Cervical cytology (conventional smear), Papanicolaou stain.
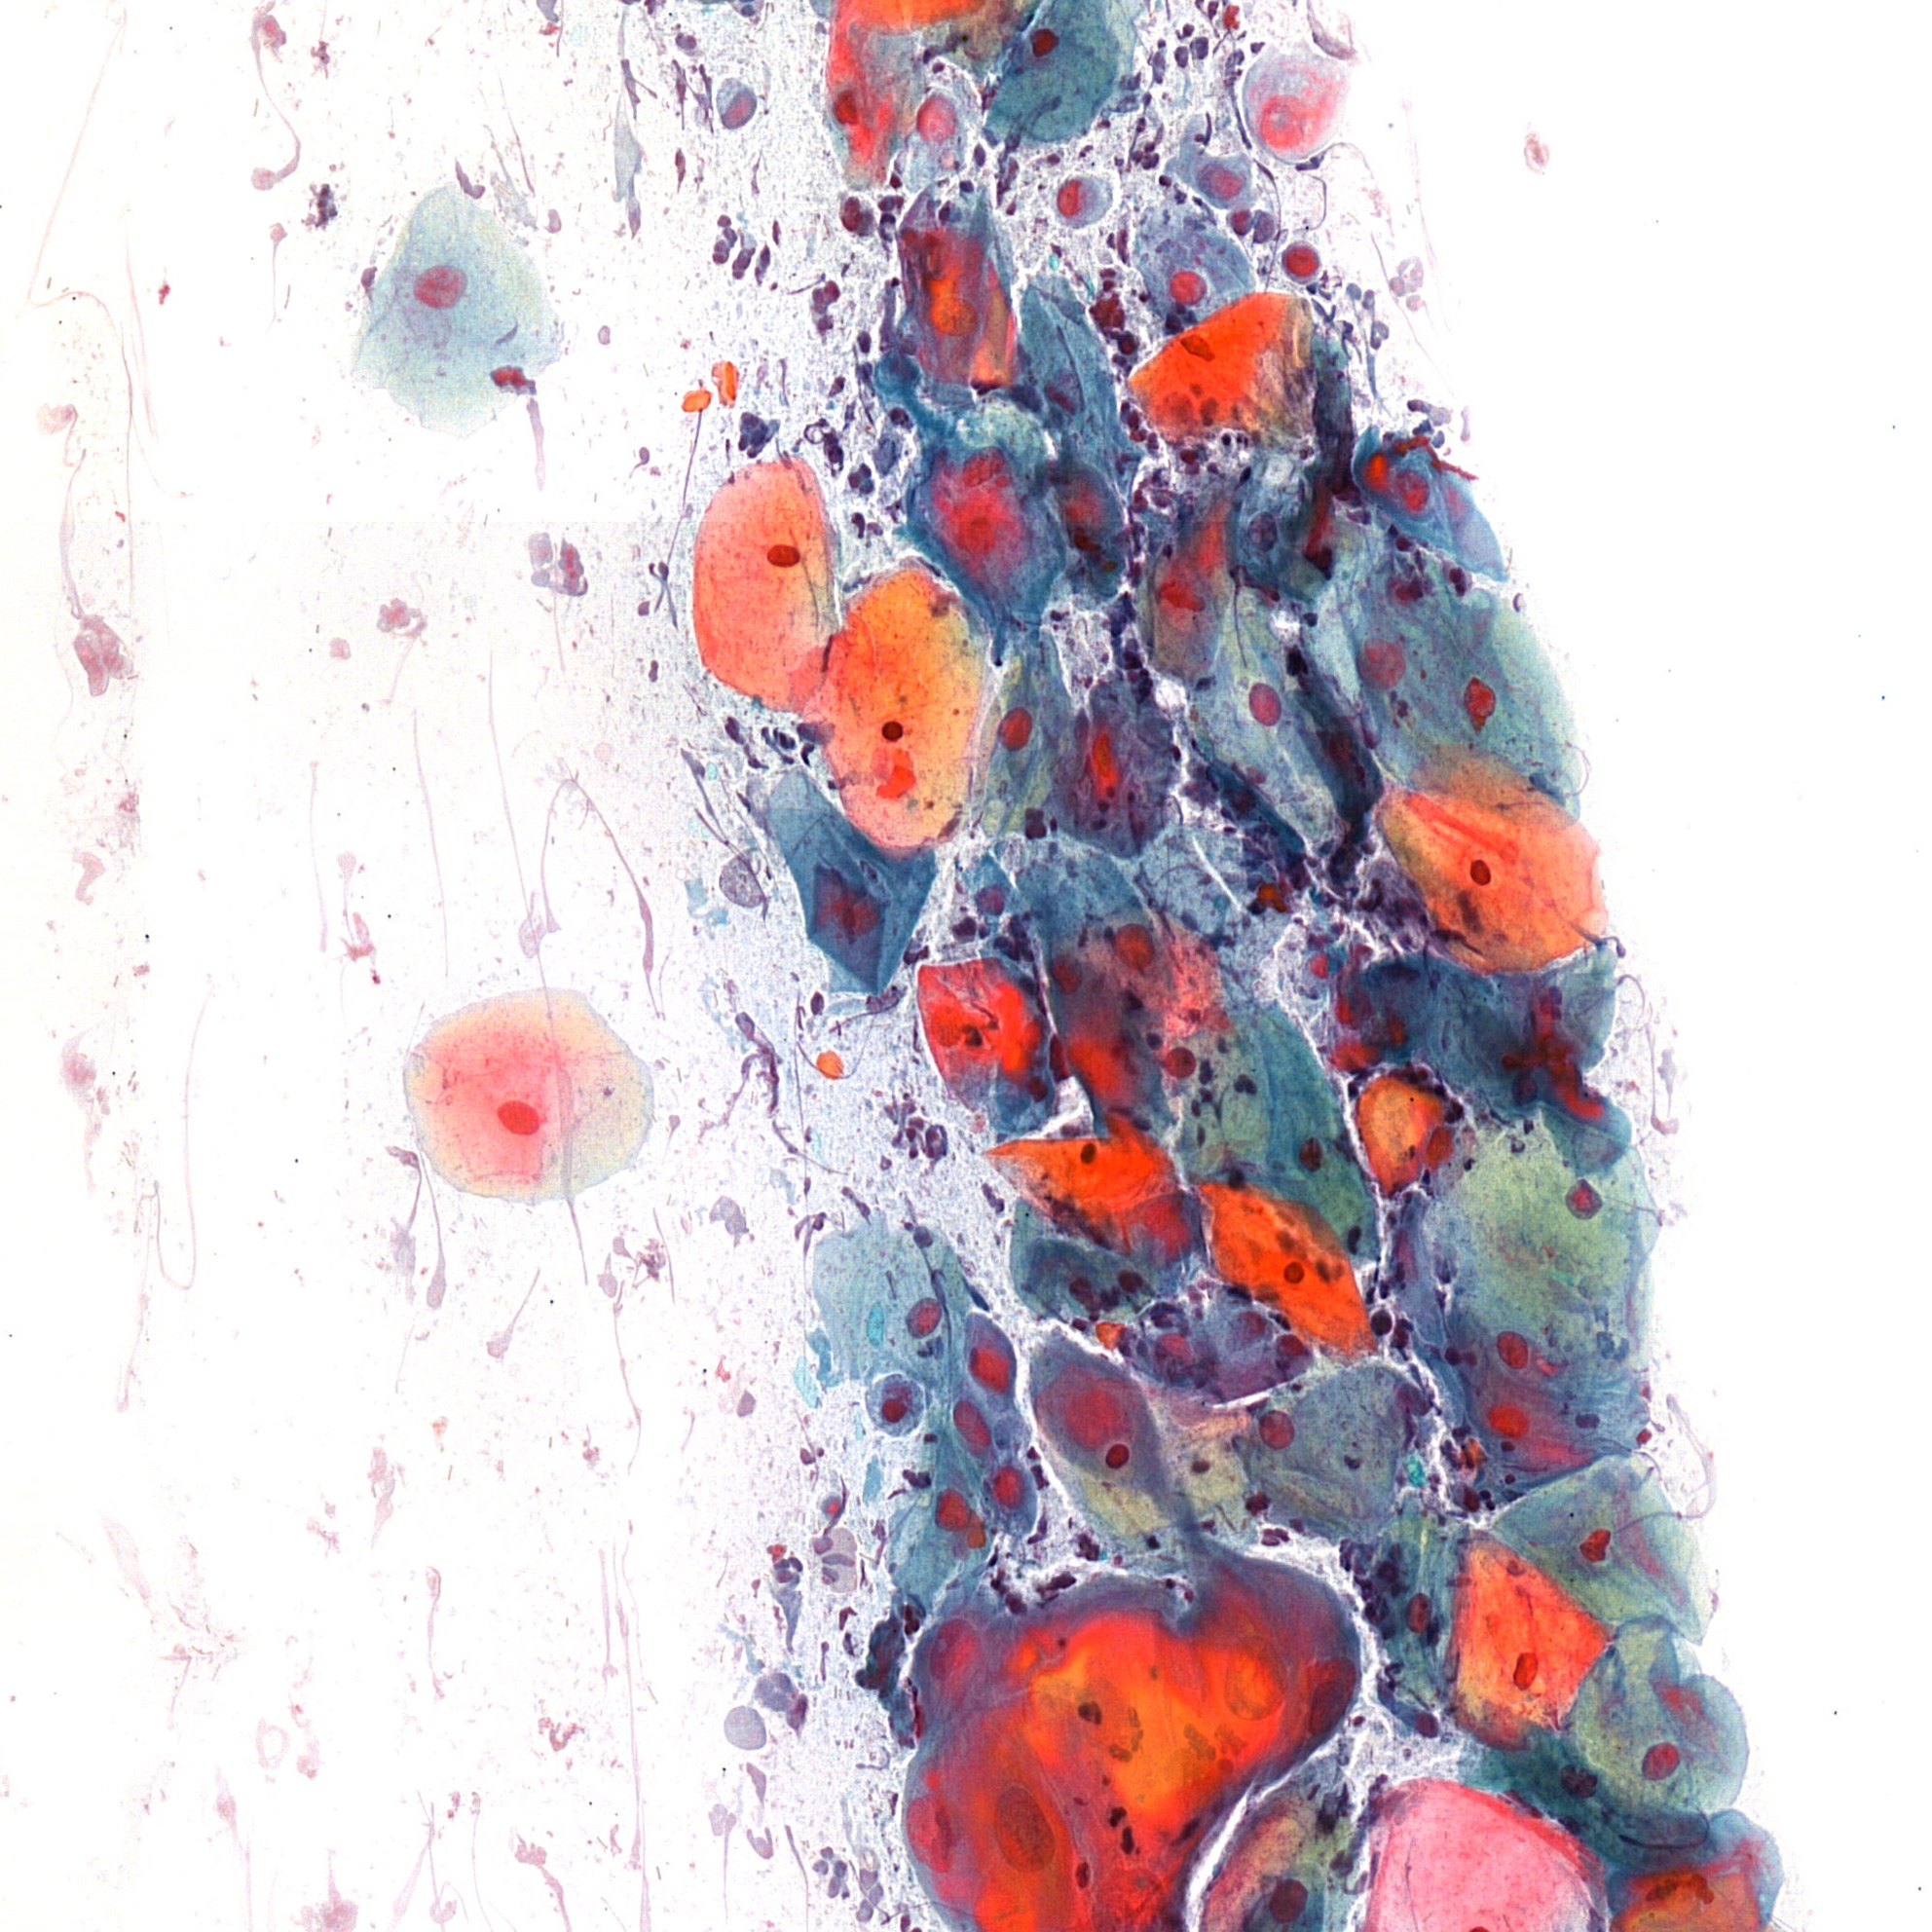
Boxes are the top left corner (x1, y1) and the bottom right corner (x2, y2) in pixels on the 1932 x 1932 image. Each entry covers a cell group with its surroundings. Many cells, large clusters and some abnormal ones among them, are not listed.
1. Epithelial cell abnormality: x1=821, y1=1521, x2=1119, y2=1932